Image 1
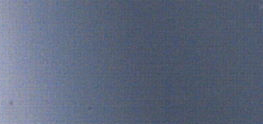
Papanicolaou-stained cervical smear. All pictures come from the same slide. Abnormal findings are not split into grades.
Read as unsuitable for assessment.
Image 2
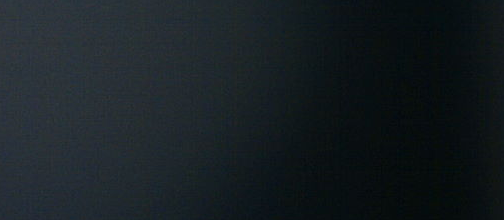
Unsuitable for assessment.
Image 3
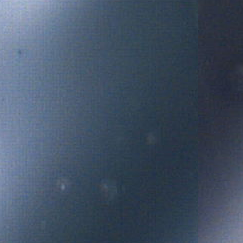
Unsuitable for assessment.
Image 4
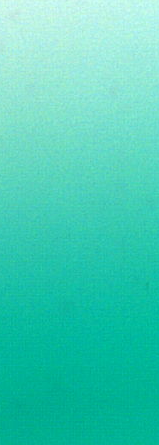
Seen here: unsuitable for assessment.
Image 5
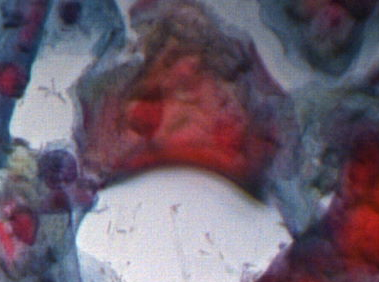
Classified as unsuitable for assessment.
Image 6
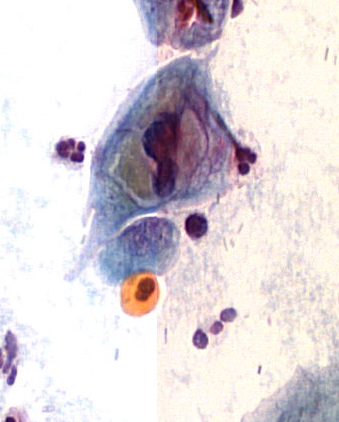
Abnormal epithelial cells.
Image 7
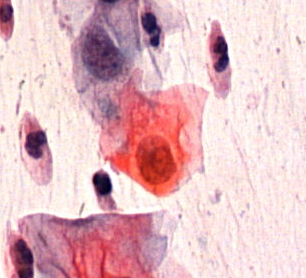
Seen here: abnormal epithelial cells.
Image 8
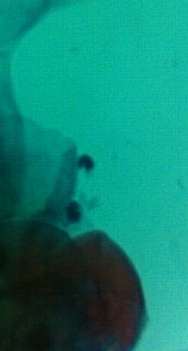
Interpretation: unsuitable for assessment.